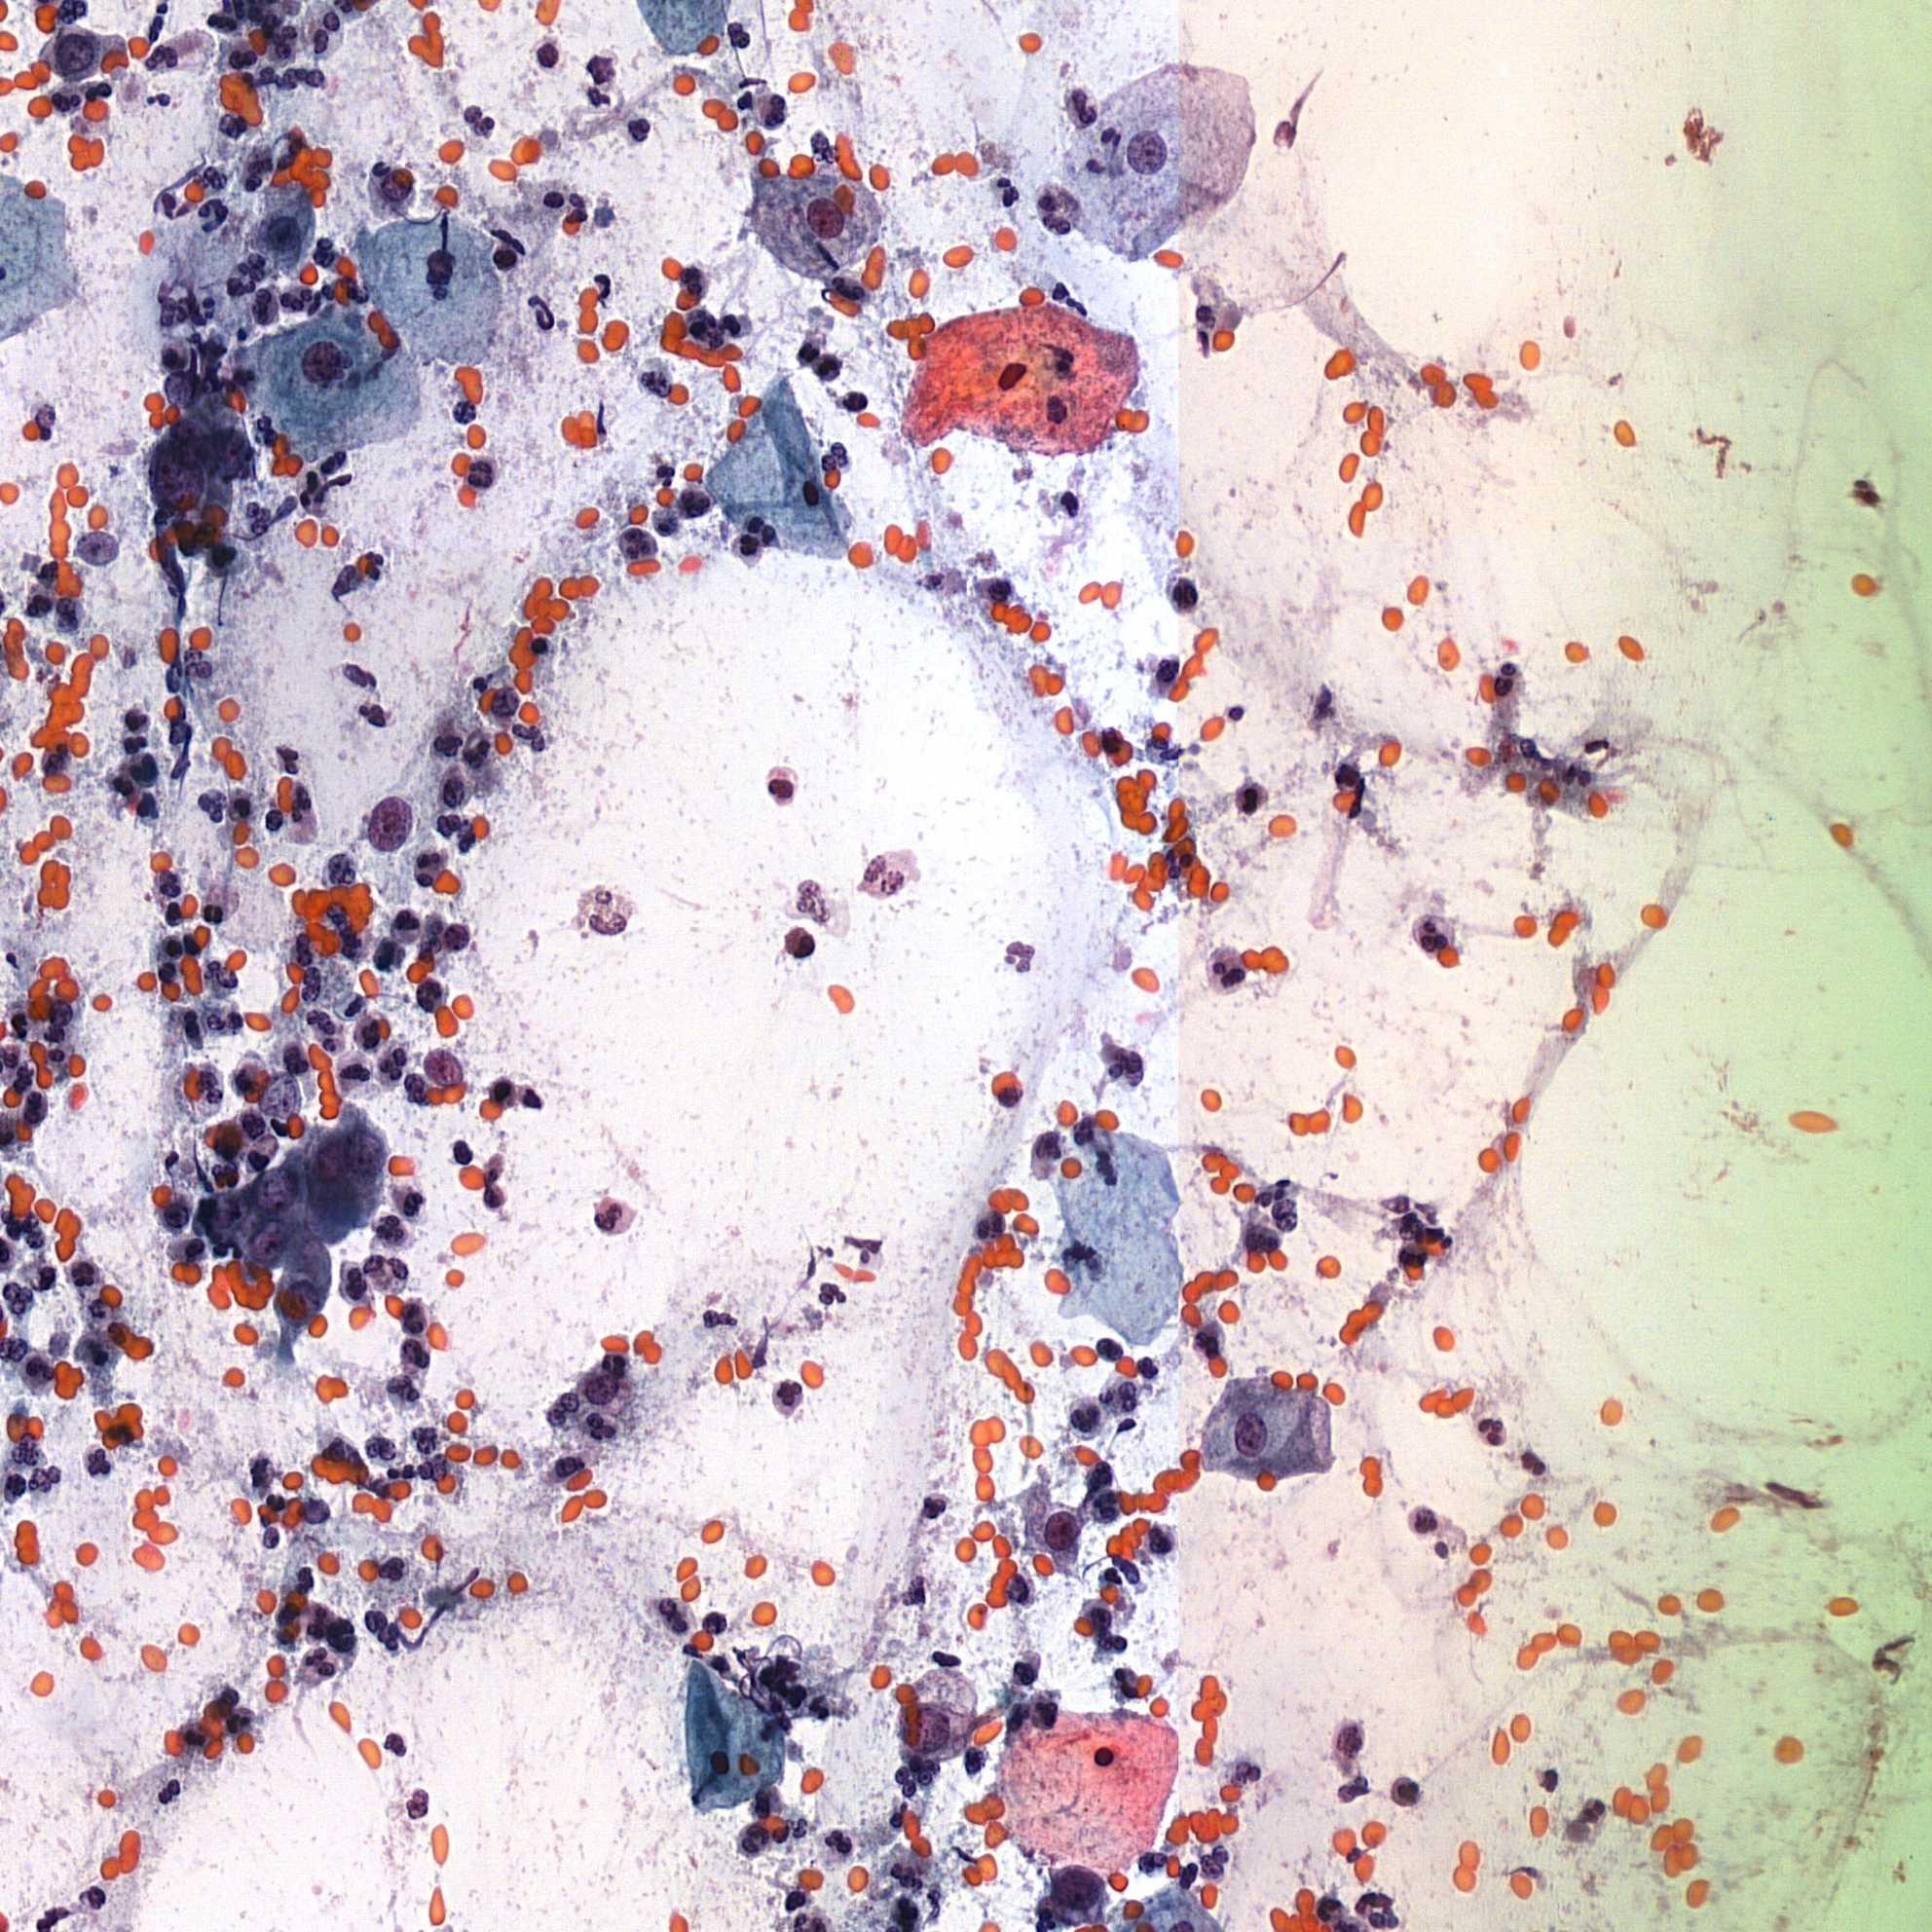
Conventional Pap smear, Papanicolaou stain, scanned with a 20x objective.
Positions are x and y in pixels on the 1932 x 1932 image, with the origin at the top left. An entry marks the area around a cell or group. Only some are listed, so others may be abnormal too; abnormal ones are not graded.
- x=687, y=25: not interpretable
- x=373, y=344: abnormal epithelial cells
- x=1022, y=384: normal, NILM
- x=773, y=474: normal, NILM
- x=277, y=1174: normal, NILM
- x=1274, y=1427: normal, NILM
- x=740, y=1739: normal, NILM